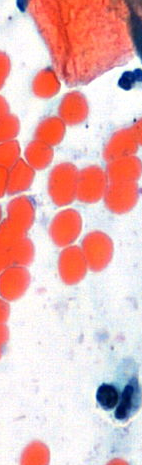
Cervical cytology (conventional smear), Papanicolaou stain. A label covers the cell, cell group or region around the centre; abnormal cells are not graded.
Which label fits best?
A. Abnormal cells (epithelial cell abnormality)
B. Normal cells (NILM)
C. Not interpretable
C. Not interpretable